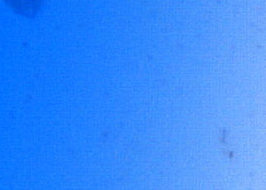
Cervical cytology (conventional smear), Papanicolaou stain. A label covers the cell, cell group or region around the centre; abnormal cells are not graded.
Screening result: not suitable for evaluation